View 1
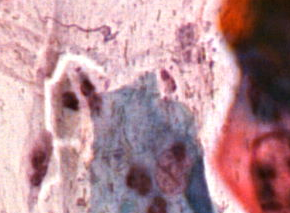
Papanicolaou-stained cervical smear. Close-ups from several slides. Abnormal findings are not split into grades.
{"screening_result": "normal cells (NILM)"}
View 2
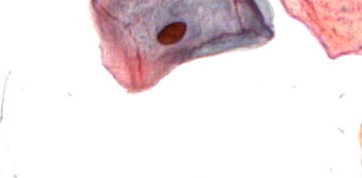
{"screening_result": "normal cells (NILM)"}
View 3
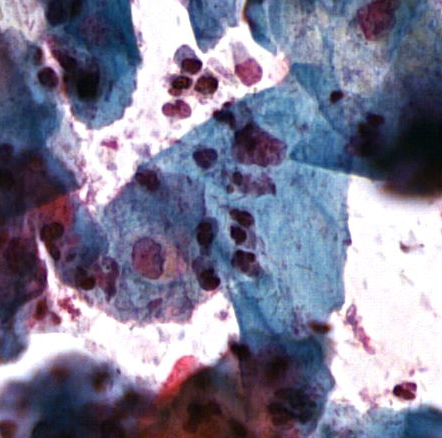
{"screening_result": "abnormal cells (epithelial cell abnormality)"}
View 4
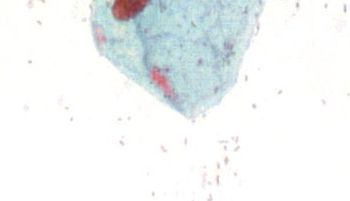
{"screening_result": "not interpretable"}
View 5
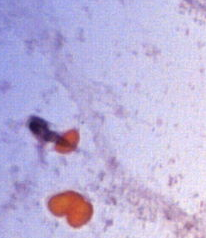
{"screening_result": "not interpretable"}
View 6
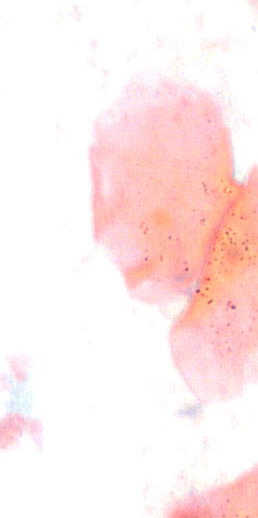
{"screening_result": "not interpretable"}
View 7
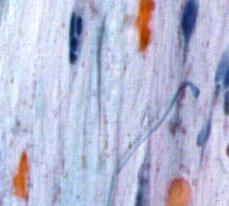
{"screening_result": "not interpretable"}
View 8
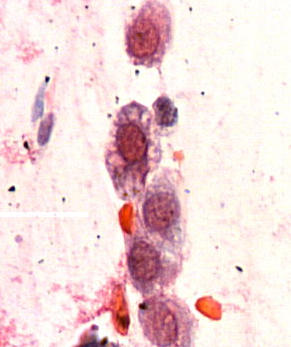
{"screening_result": "normal cells (NILM)"}